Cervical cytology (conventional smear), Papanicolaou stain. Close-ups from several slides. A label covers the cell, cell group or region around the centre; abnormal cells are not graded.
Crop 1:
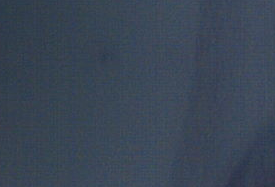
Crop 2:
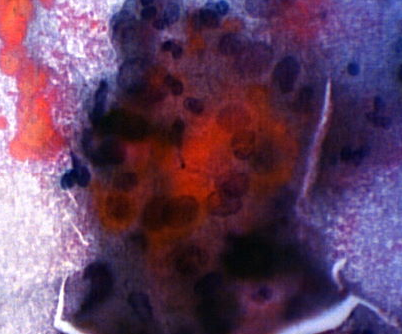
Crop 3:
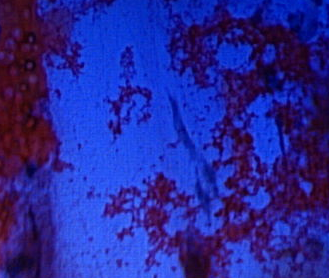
Crop 1: not interpretable
Crop 2: abnormal cells (epithelial cell abnormality)
Crop 3: not interpretable